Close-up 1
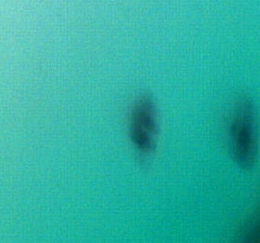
Papanicolaou-stained cervical smear.
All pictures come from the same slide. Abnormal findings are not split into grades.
Not suitable for evaluation.
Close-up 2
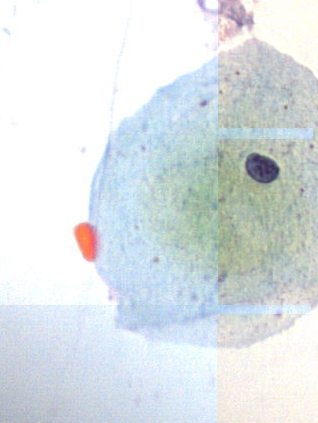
Seen here: not suitable for evaluation.
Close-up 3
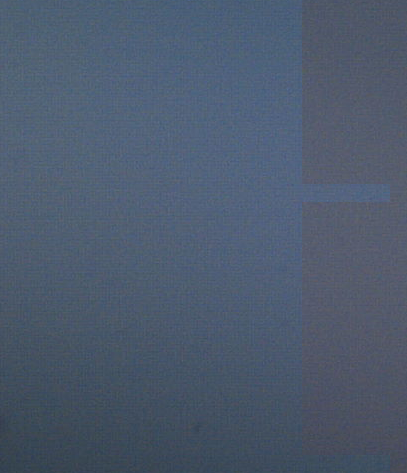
Read as not suitable for evaluation.